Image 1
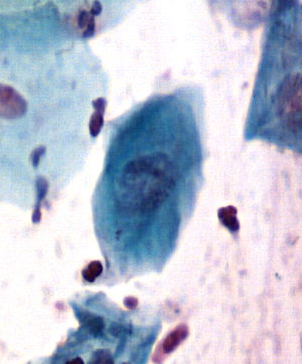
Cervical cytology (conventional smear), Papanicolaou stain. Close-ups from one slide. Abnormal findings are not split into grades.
Abnormal epithelial cells.
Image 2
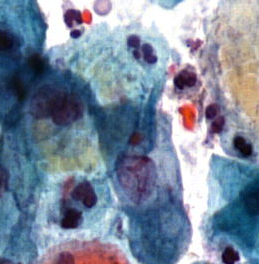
Classified as abnormal epithelial cells.
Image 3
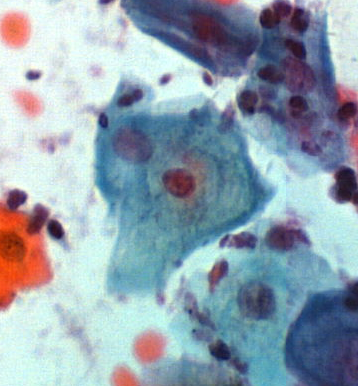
Read as negative for intraepithelial lesion or malignancy (NILM).
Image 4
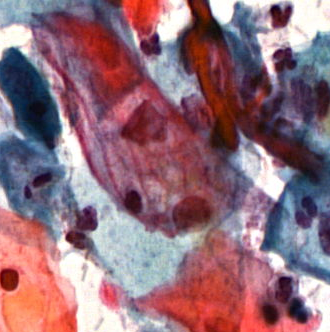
Classified as abnormal epithelial cells.
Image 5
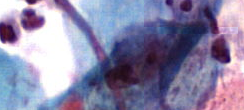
Read as negative for intraepithelial lesion or malignancy (NILM).